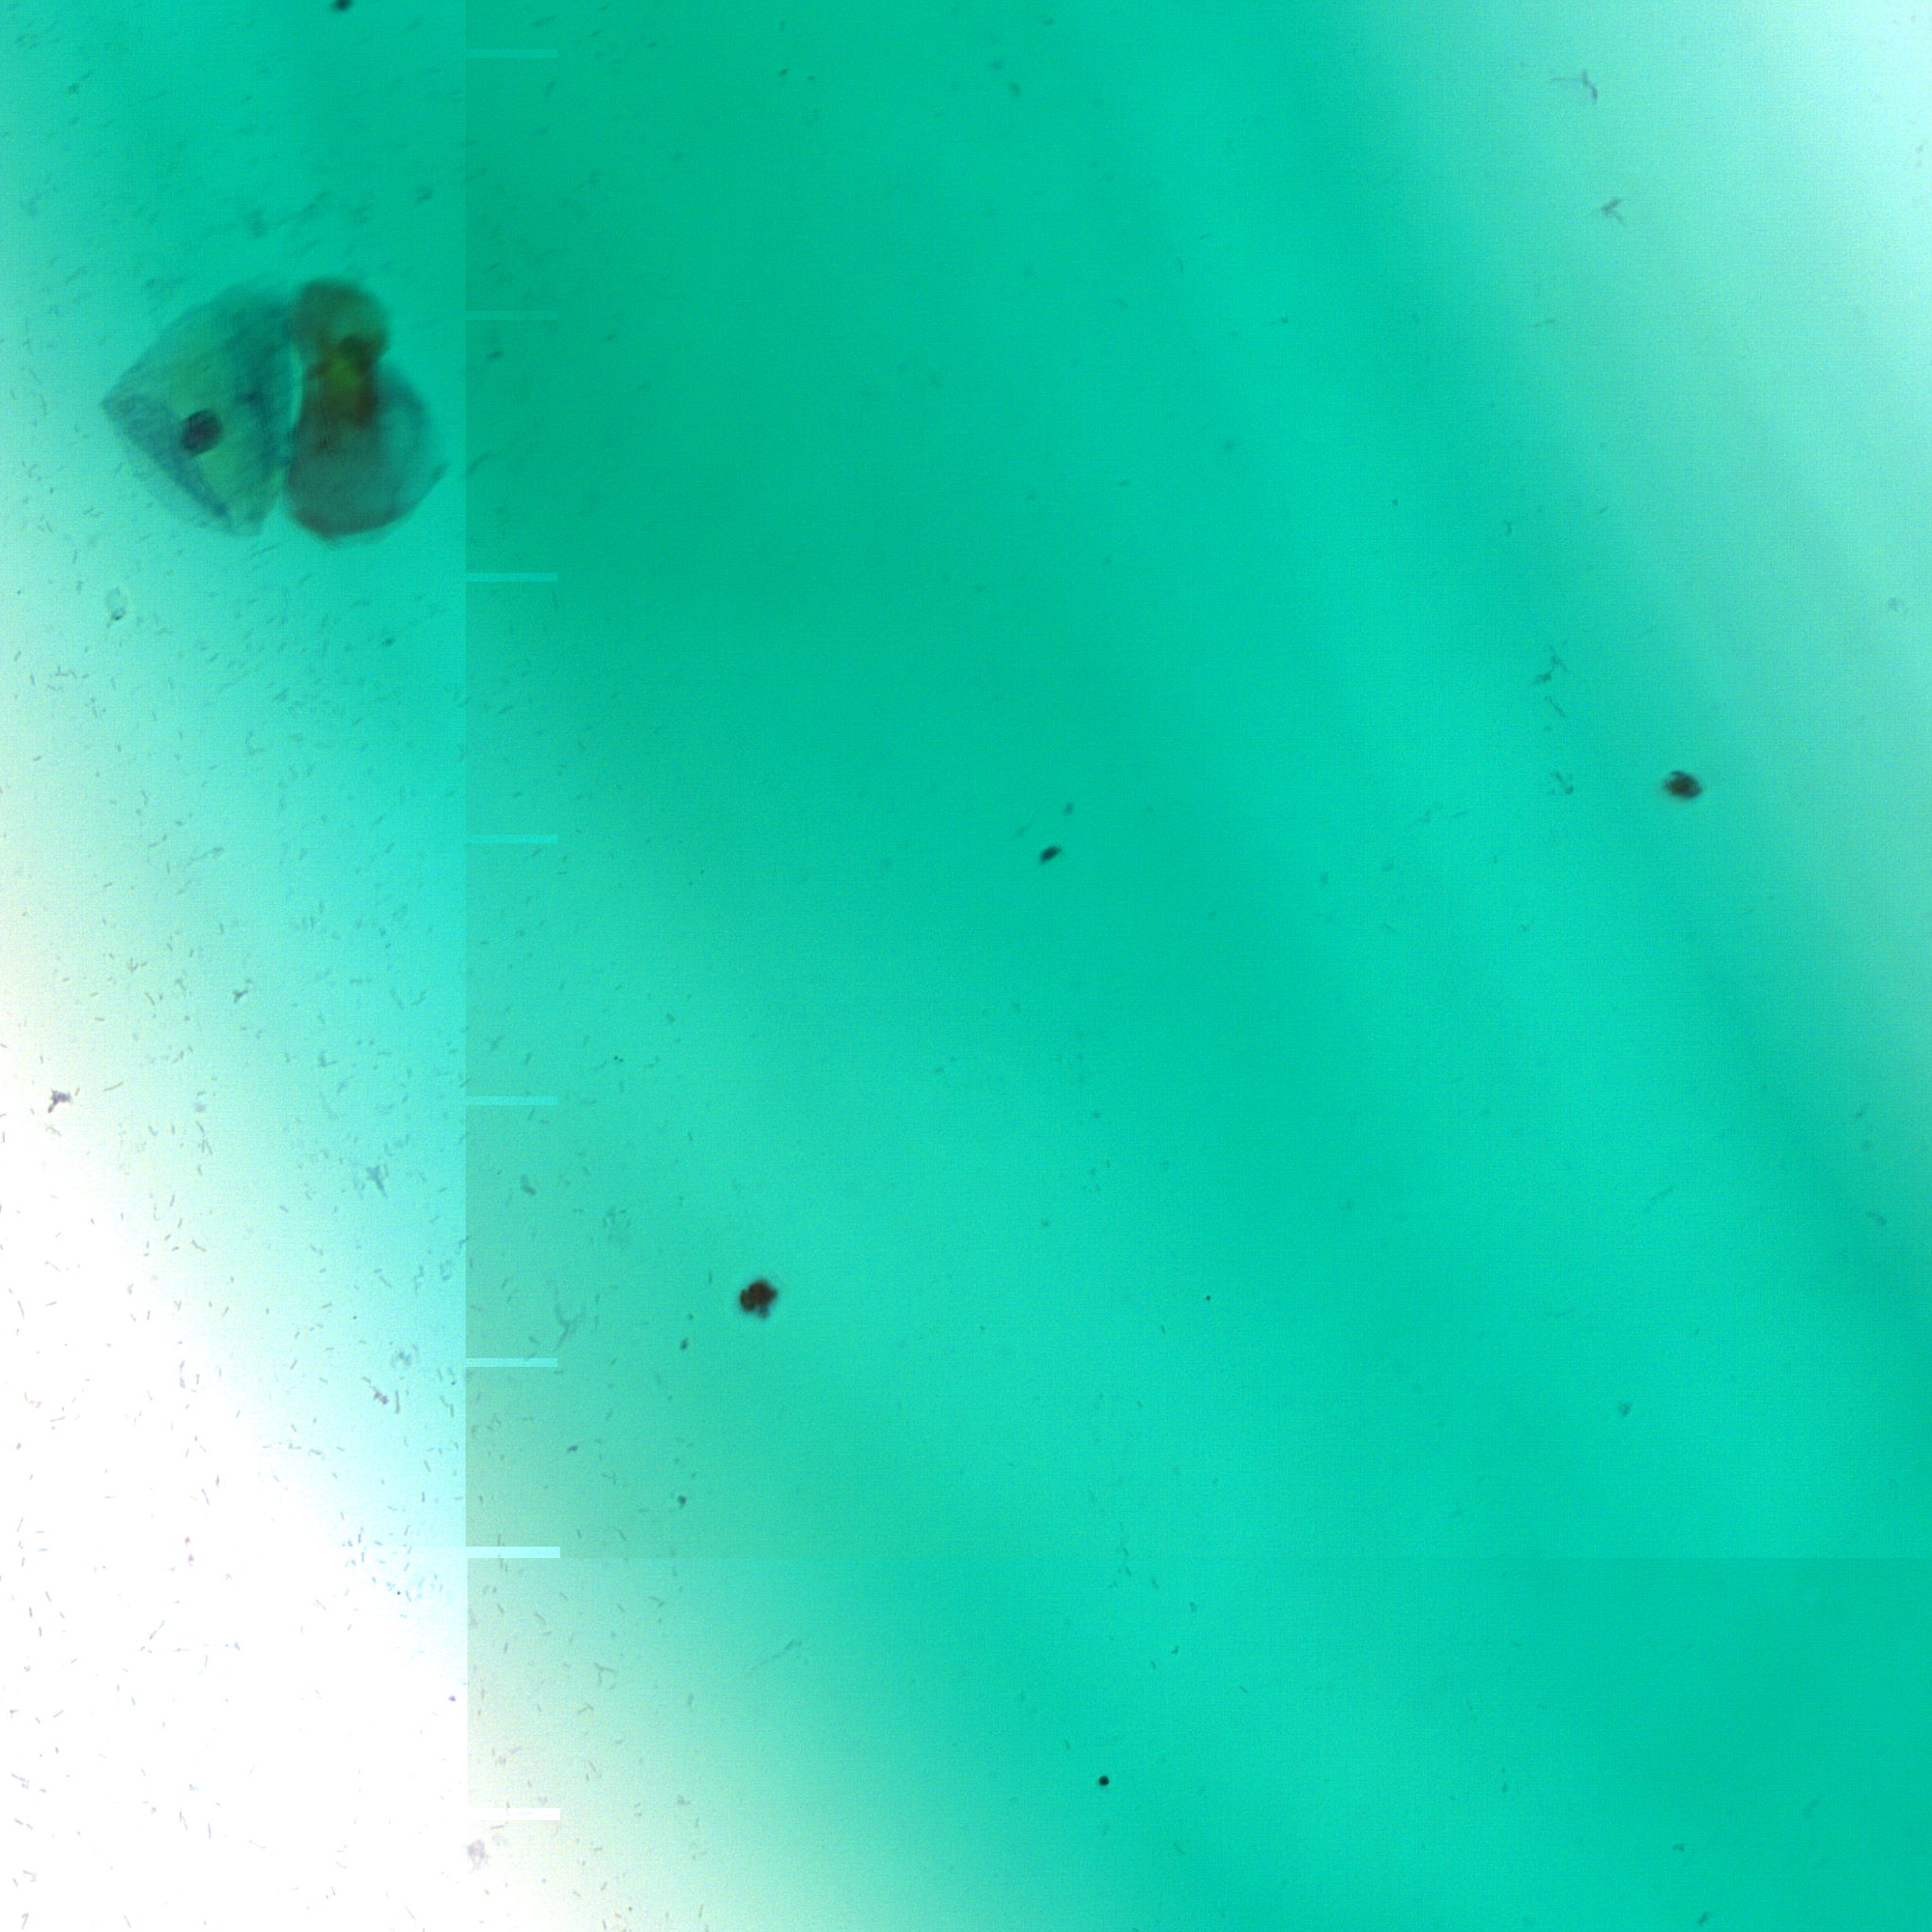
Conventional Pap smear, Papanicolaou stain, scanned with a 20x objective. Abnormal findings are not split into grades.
Interpretation: unsuitable for assessment.